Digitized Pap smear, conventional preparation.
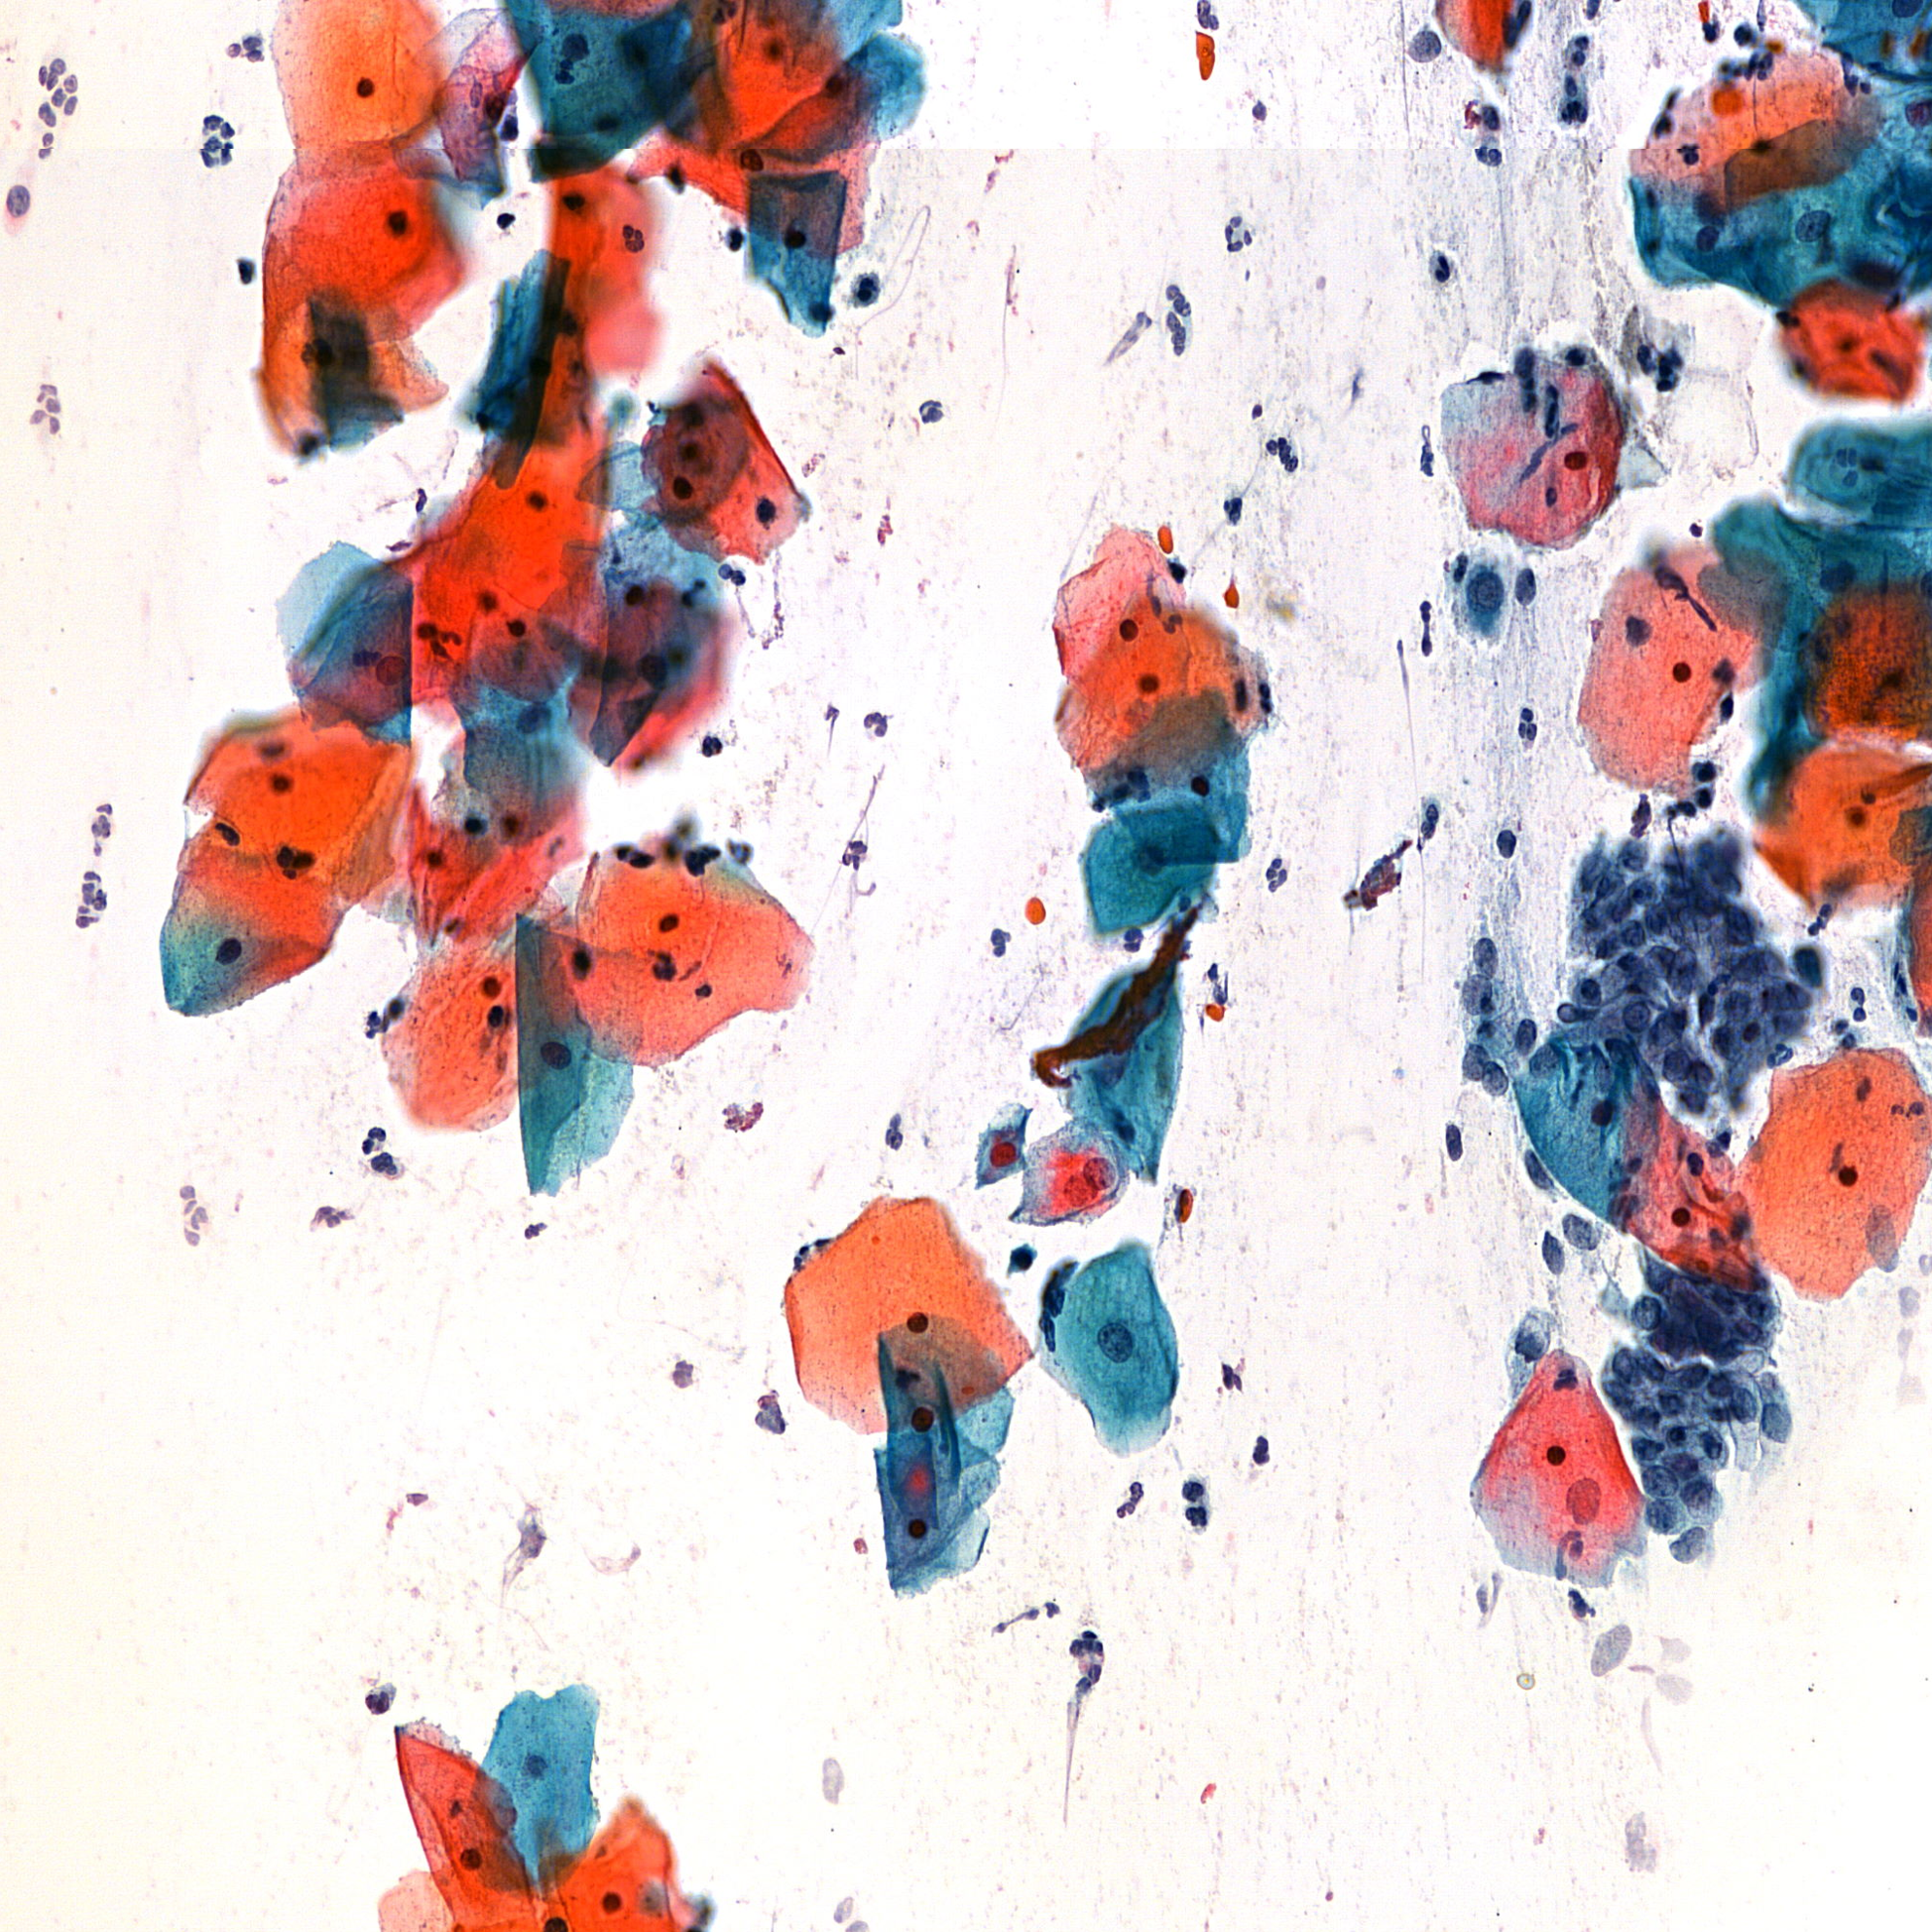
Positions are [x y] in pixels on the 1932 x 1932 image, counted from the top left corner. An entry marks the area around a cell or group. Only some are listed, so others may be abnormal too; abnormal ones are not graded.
Epithelial cell abnormality: [1111 1343]
Negative for intraepithelial lesion or malignancy (NILM): [572 62]; [357 276]; [732 452]; [1535 460]; [1158 729]; [484 756]; [694 940]; [897 1391]; [1568 1458]